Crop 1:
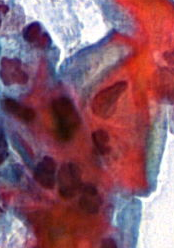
Papanicolaou-stained cervical smear.
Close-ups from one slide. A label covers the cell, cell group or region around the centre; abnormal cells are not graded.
Read as negative for intraepithelial lesion or malignancy (NILM).
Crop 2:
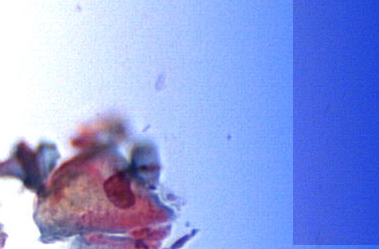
Read as negative for intraepithelial lesion or malignancy (NILM).
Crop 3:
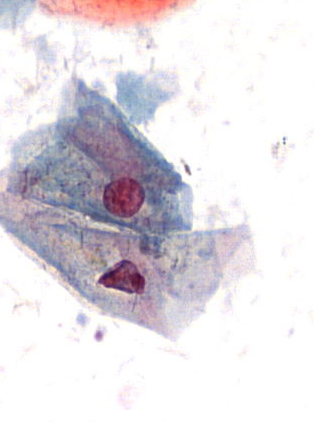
Classified as negative for intraepithelial lesion or malignancy (NILM).
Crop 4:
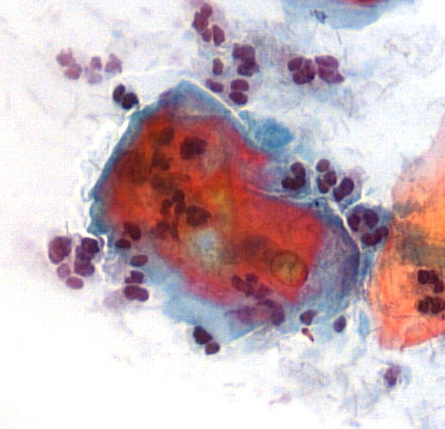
Read as negative for intraepithelial lesion or malignancy (NILM).
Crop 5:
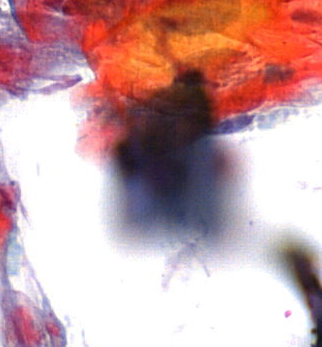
Not interpretable.